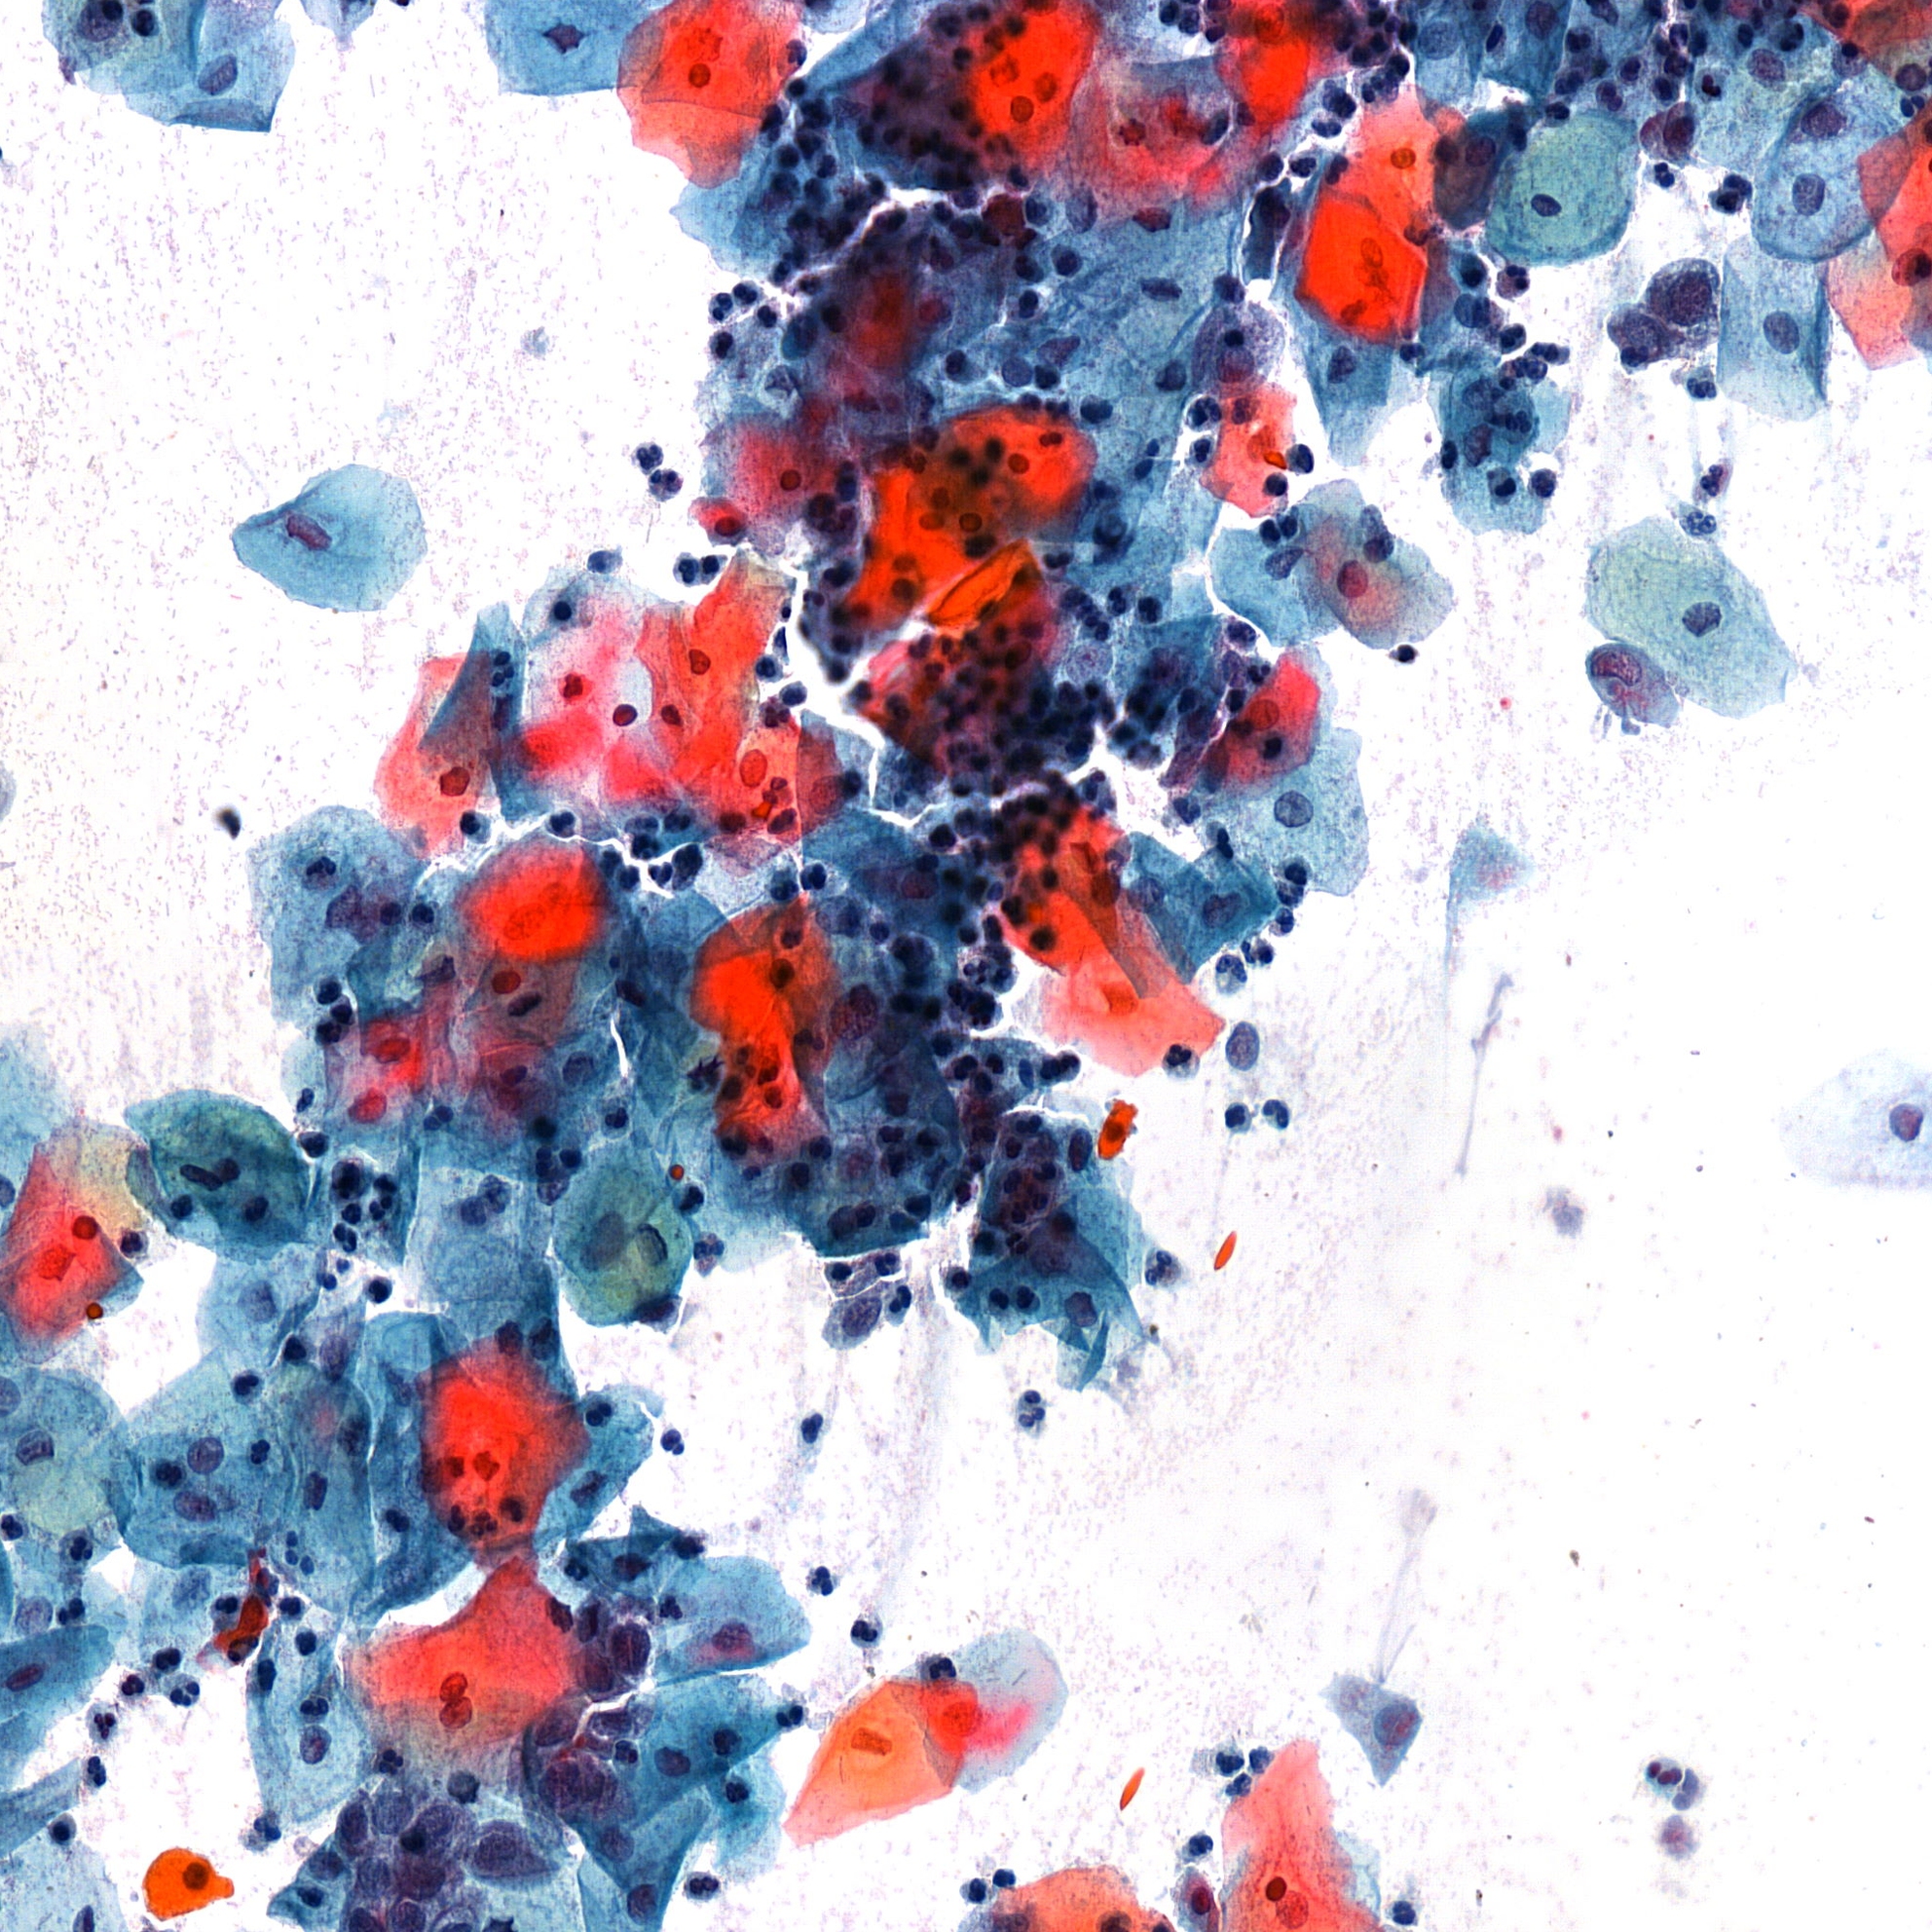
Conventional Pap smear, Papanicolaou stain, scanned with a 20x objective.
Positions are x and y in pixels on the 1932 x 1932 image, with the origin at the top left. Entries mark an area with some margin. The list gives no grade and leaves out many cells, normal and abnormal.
1. Normal cells (NILM): x=1546, y=45
2. Normal cells (NILM): x=188, y=61
3. Normal cells (NILM): x=1276, y=62
4. Normal cells (NILM): x=1025, y=110
5. Normal cells (NILM): x=1501, y=437
6. Normal cells (NILM): x=324, y=541
7. Normal cells (NILM): x=1336, y=567
8. Normal cells (NILM): x=1690, y=621
9. Normal cells (NILM): x=529, y=913
10. Normal cells (NILM): x=333, y=917
11. Normal cells (NILM): x=1105, y=934
12. Normal cells (NILM): x=432, y=1064
13. Normal cells (NILM): x=63, y=1245
14. Normal cells (NILM): x=1294, y=1822
15. Abnormal epithelial cells: x=329, y=1899